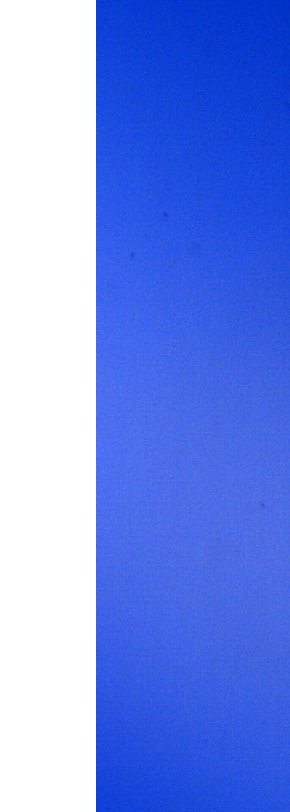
Digitized Pap smear, conventional preparation.
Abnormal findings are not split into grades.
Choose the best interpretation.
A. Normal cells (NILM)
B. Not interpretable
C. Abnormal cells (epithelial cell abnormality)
B. Not interpretable